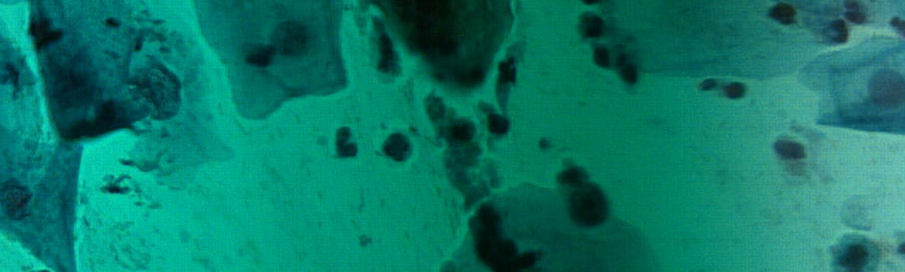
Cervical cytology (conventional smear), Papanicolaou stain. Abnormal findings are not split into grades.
No epithelial abnormality (NILM).